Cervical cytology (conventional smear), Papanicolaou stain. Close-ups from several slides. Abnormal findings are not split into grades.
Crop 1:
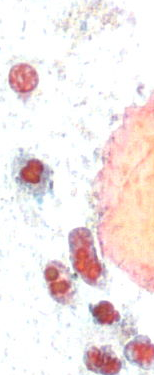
Screening result: unsuitable for assessment
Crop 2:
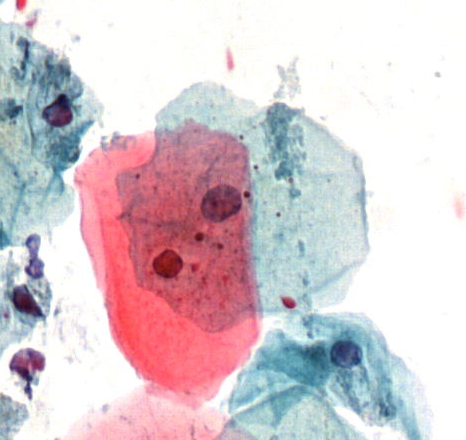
Screening result: normal cells (NILM)
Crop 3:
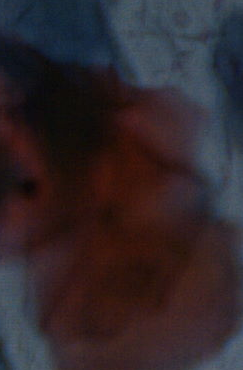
Screening result: unsuitable for assessment
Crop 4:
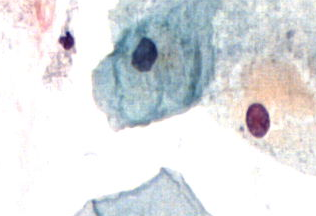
Screening result: normal cells (NILM)
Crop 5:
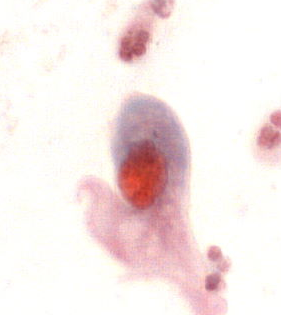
Screening result: abnormal epithelial cells